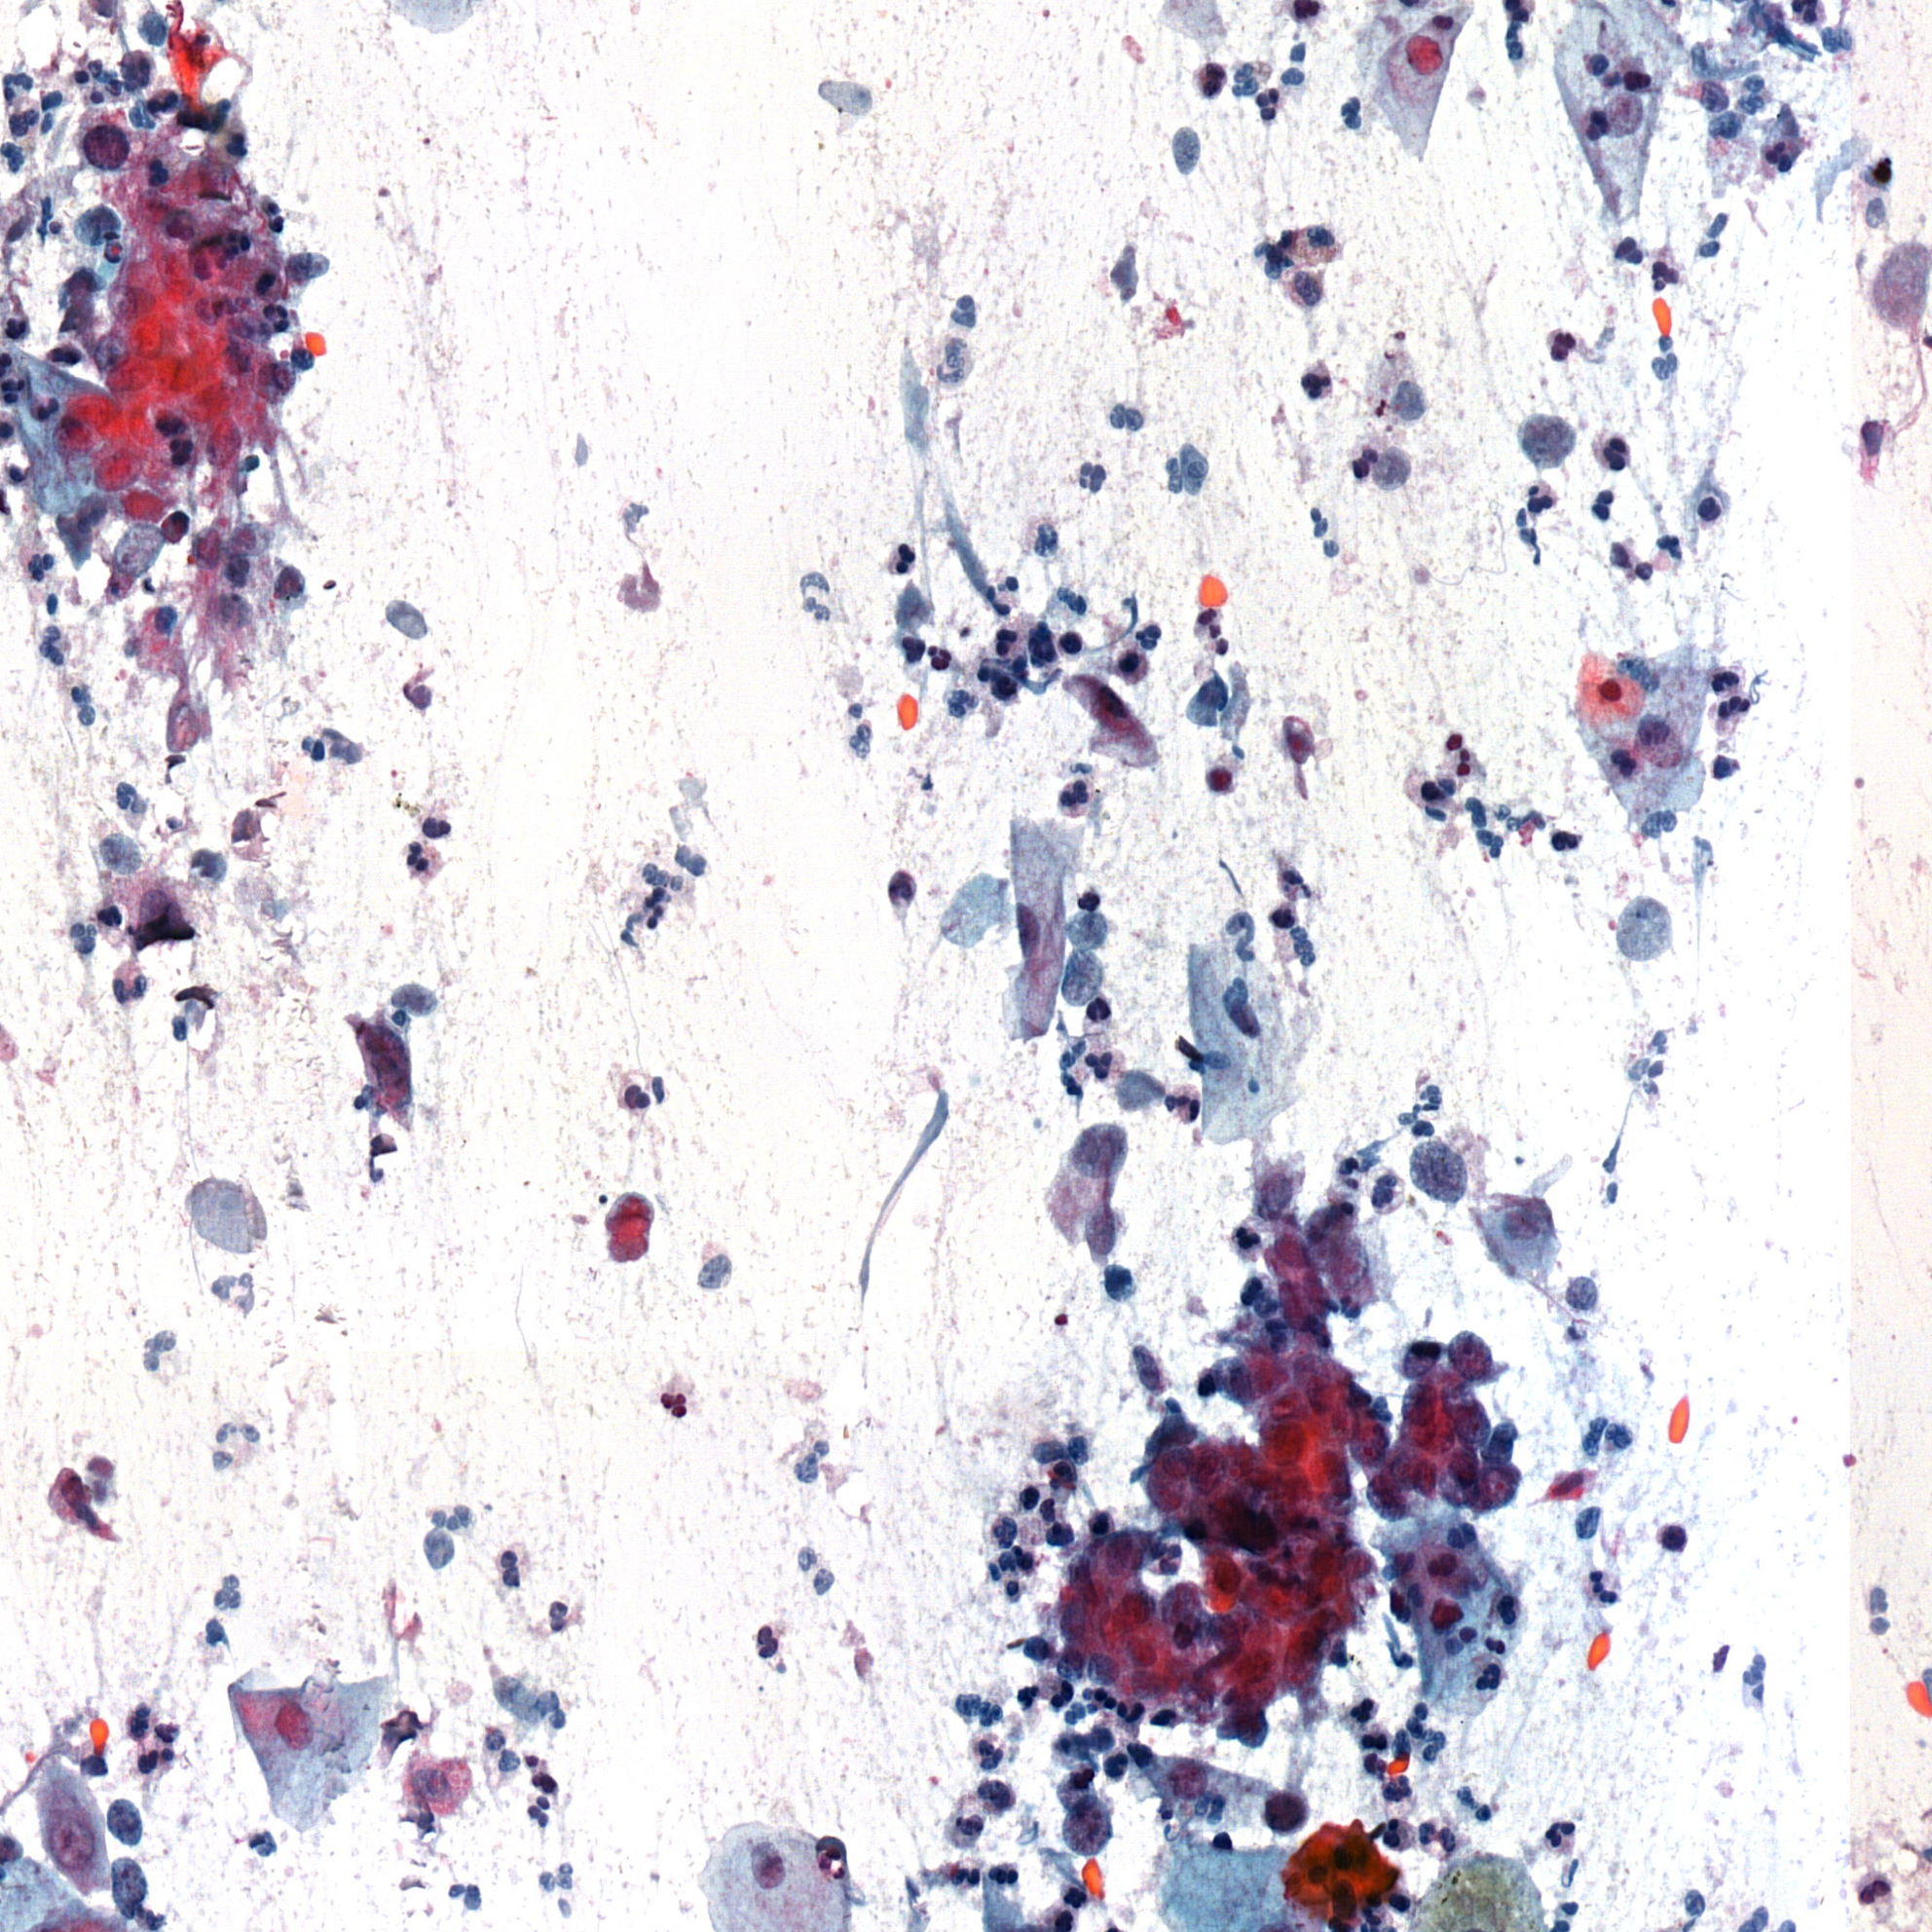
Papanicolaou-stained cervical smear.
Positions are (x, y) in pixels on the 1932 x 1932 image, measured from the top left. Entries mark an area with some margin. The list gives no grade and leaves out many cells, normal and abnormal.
Epithelial cell abnormality: (1277, 1483); (1451, 1610)
Negative for intraepithelial lesion or malignancy (NILM): (309, 1749); (785, 1884)
Not interpretable: (1236, 1891)